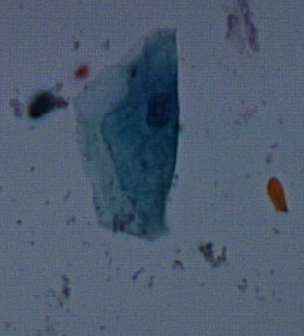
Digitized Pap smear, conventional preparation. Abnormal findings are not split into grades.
Read as negative for intraepithelial lesion or malignancy (NILM).